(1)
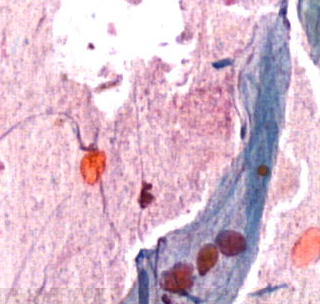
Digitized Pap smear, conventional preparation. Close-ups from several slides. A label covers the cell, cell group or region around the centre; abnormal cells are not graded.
Screening result: epithelial cell abnormality
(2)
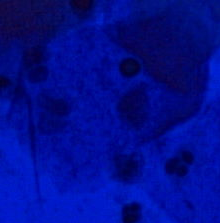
Screening result: unsuitable for assessment
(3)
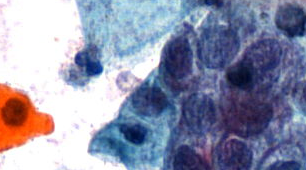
Screening result: epithelial cell abnormality
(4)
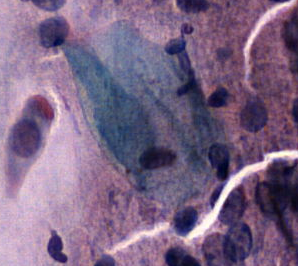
Screening result: negative for intraepithelial lesion or malignancy (NILM)